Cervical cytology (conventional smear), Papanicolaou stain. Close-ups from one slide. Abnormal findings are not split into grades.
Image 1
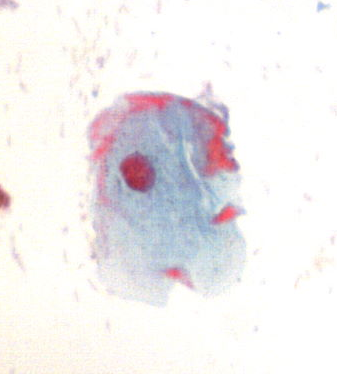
{"screening_result": "normal cells (NILM)"}
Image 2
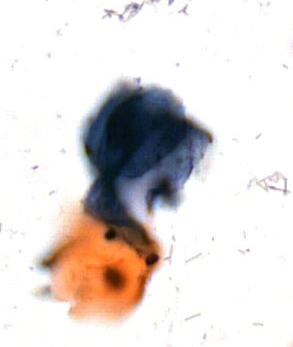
{"screening_result": "not interpretable"}
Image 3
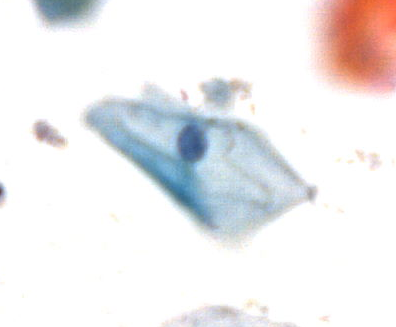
{"screening_result": "not interpretable"}
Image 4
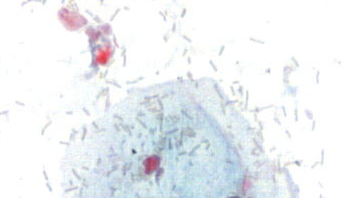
{"screening_result": "not interpretable"}
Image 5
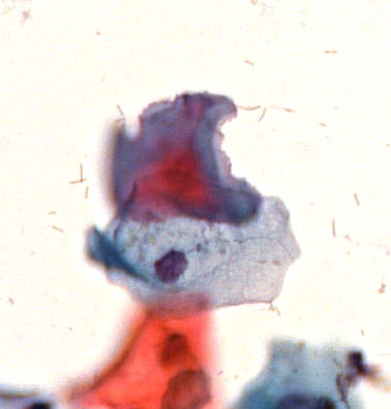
{"screening_result": "not interpretable"}
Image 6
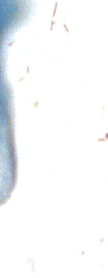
{"screening_result": "not interpretable"}